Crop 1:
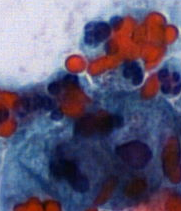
Cervical cytology (conventional smear), Papanicolaou stain.
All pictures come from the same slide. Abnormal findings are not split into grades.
Classified as unsuitable for assessment.
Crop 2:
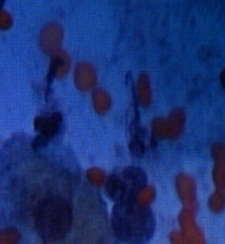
Classified as unsuitable for assessment.
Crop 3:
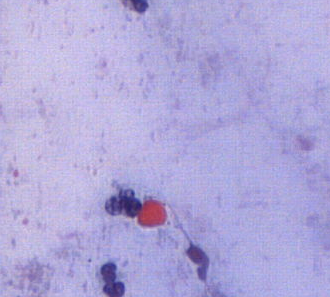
Read as unsuitable for assessment.
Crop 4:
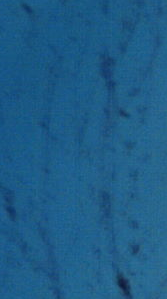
Classified as unsuitable for assessment.
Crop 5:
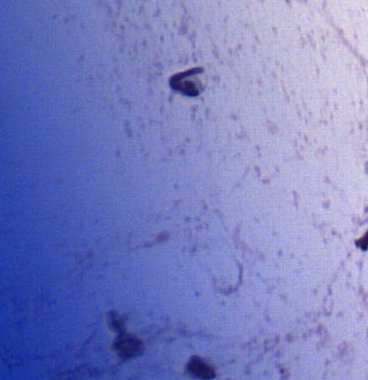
Seen here: unsuitable for assessment.